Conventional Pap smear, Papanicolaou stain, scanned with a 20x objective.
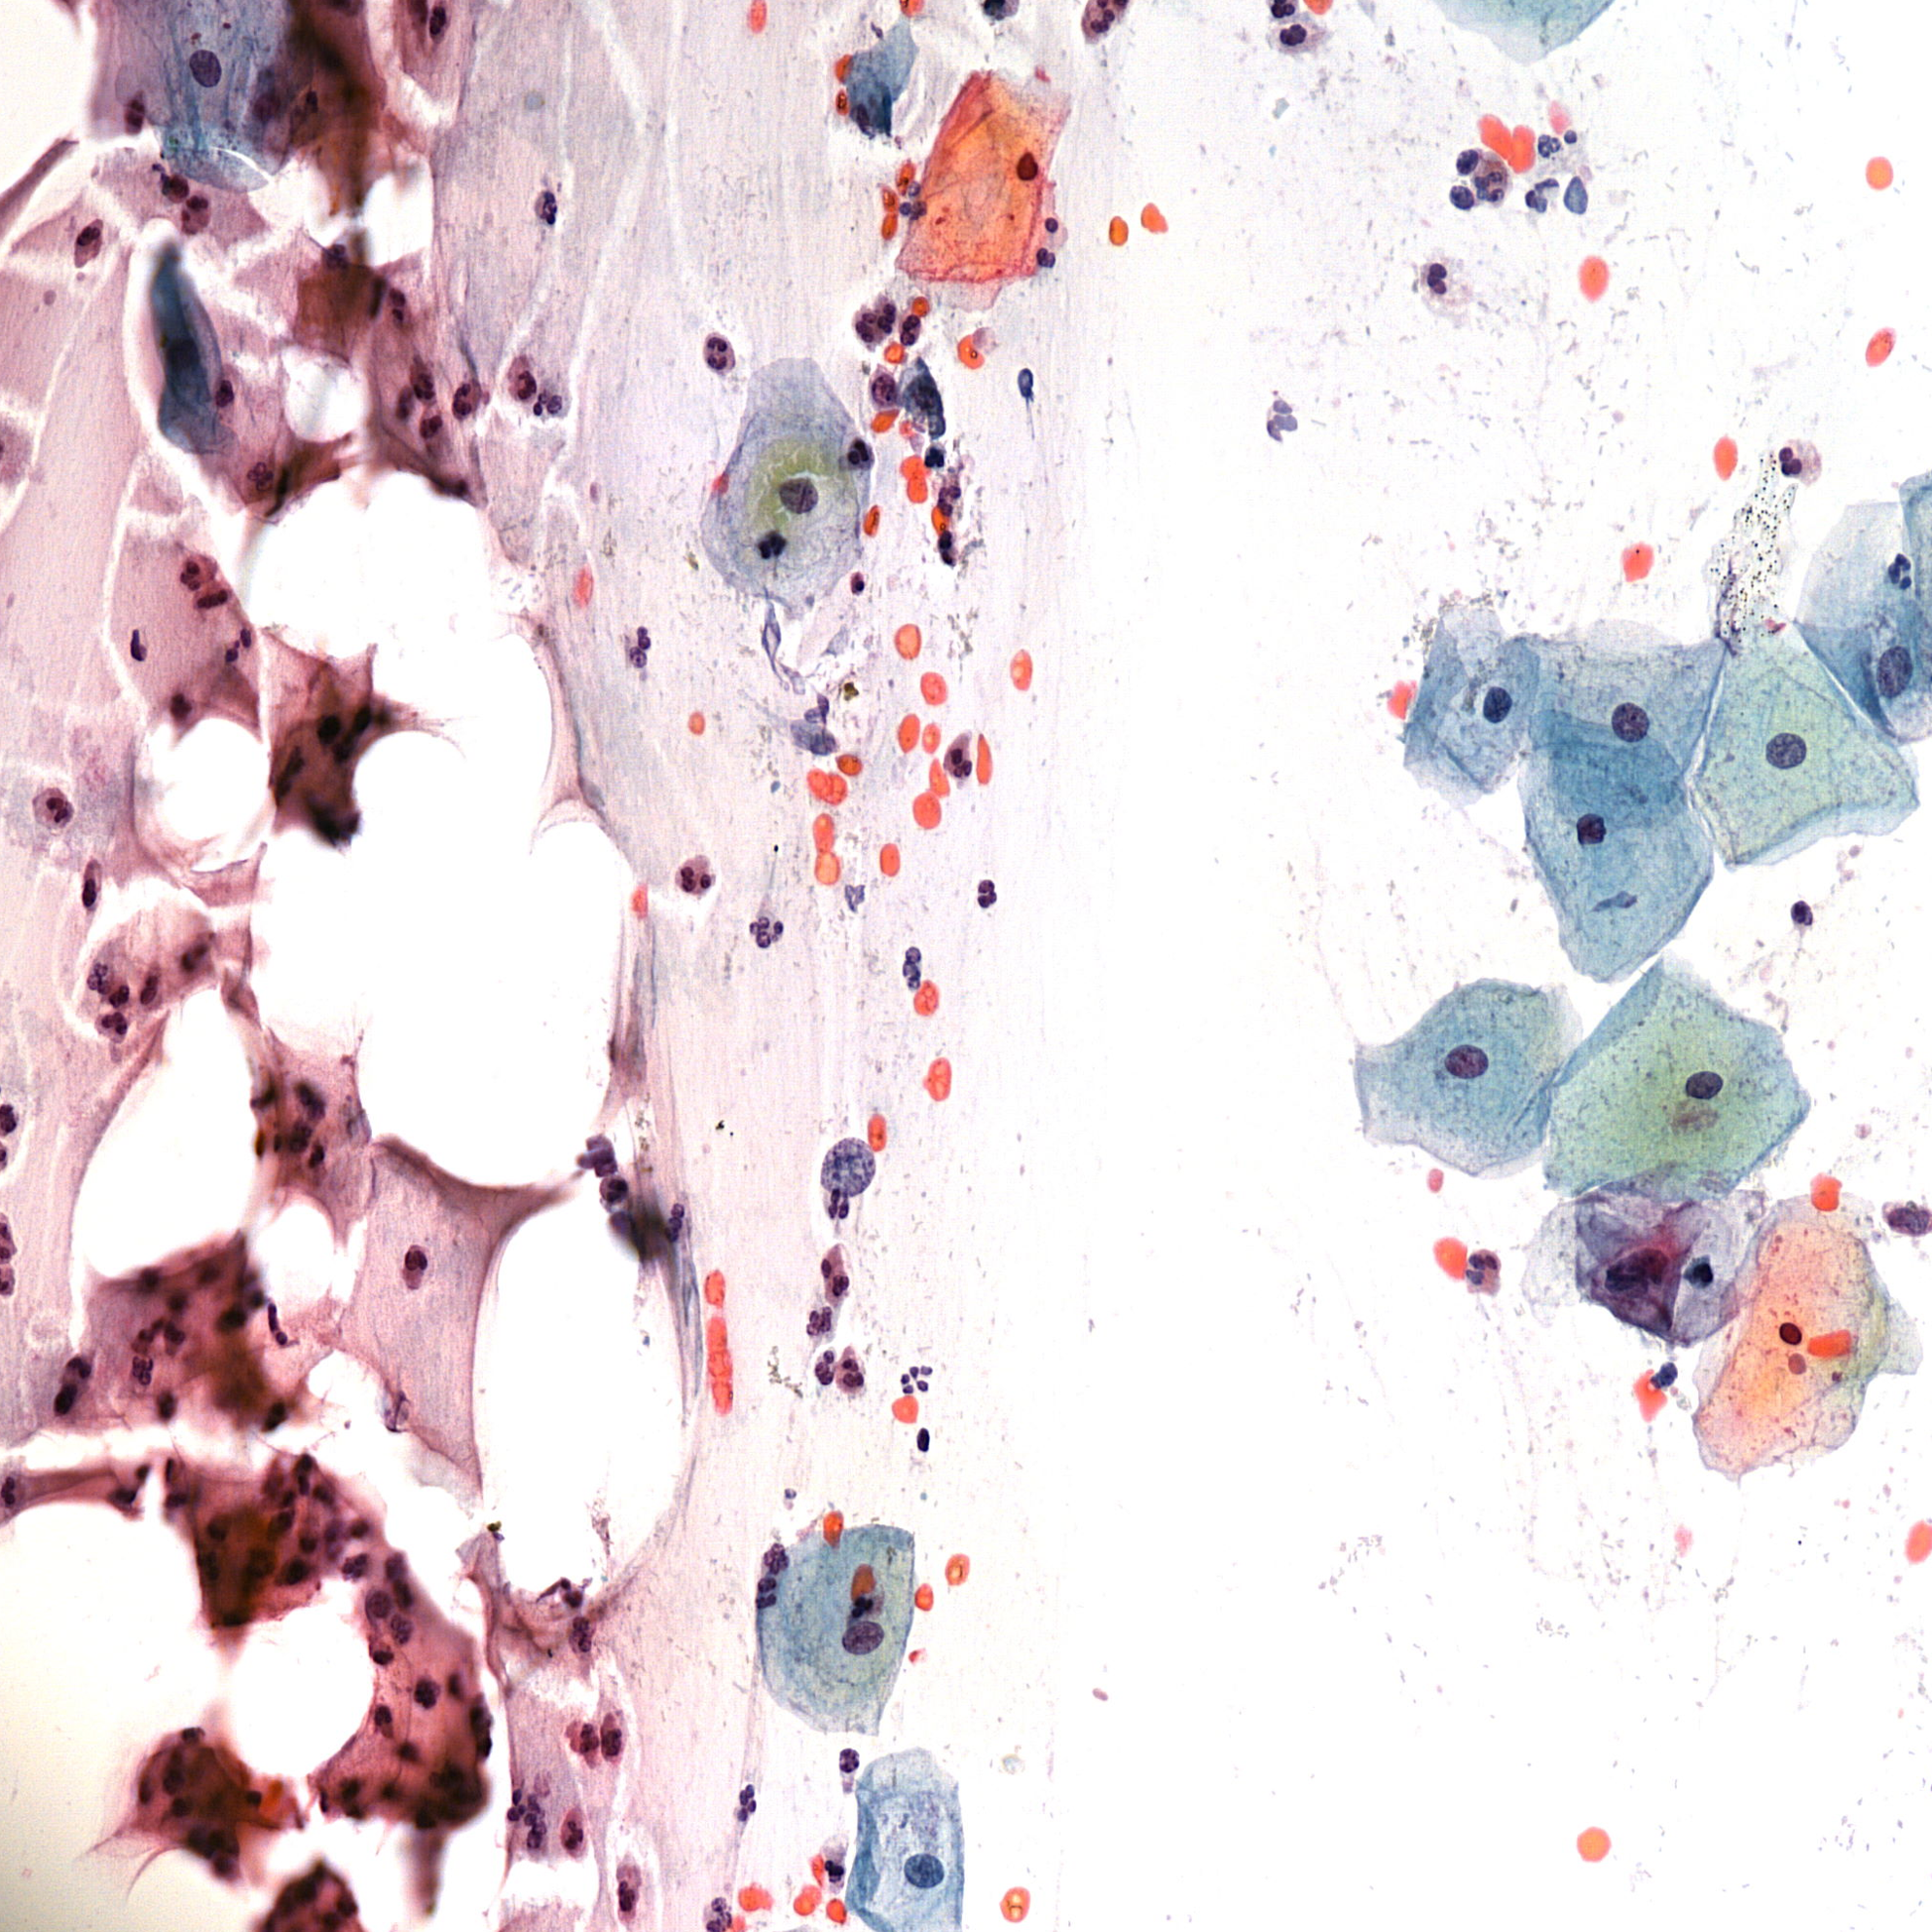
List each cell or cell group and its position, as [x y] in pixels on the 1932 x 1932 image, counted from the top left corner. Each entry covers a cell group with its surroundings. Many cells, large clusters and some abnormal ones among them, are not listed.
No epithelial abnormality (NILM): [992 193]; [1879 643]; [1712 1062]; [1453 1067]; [833 1591]